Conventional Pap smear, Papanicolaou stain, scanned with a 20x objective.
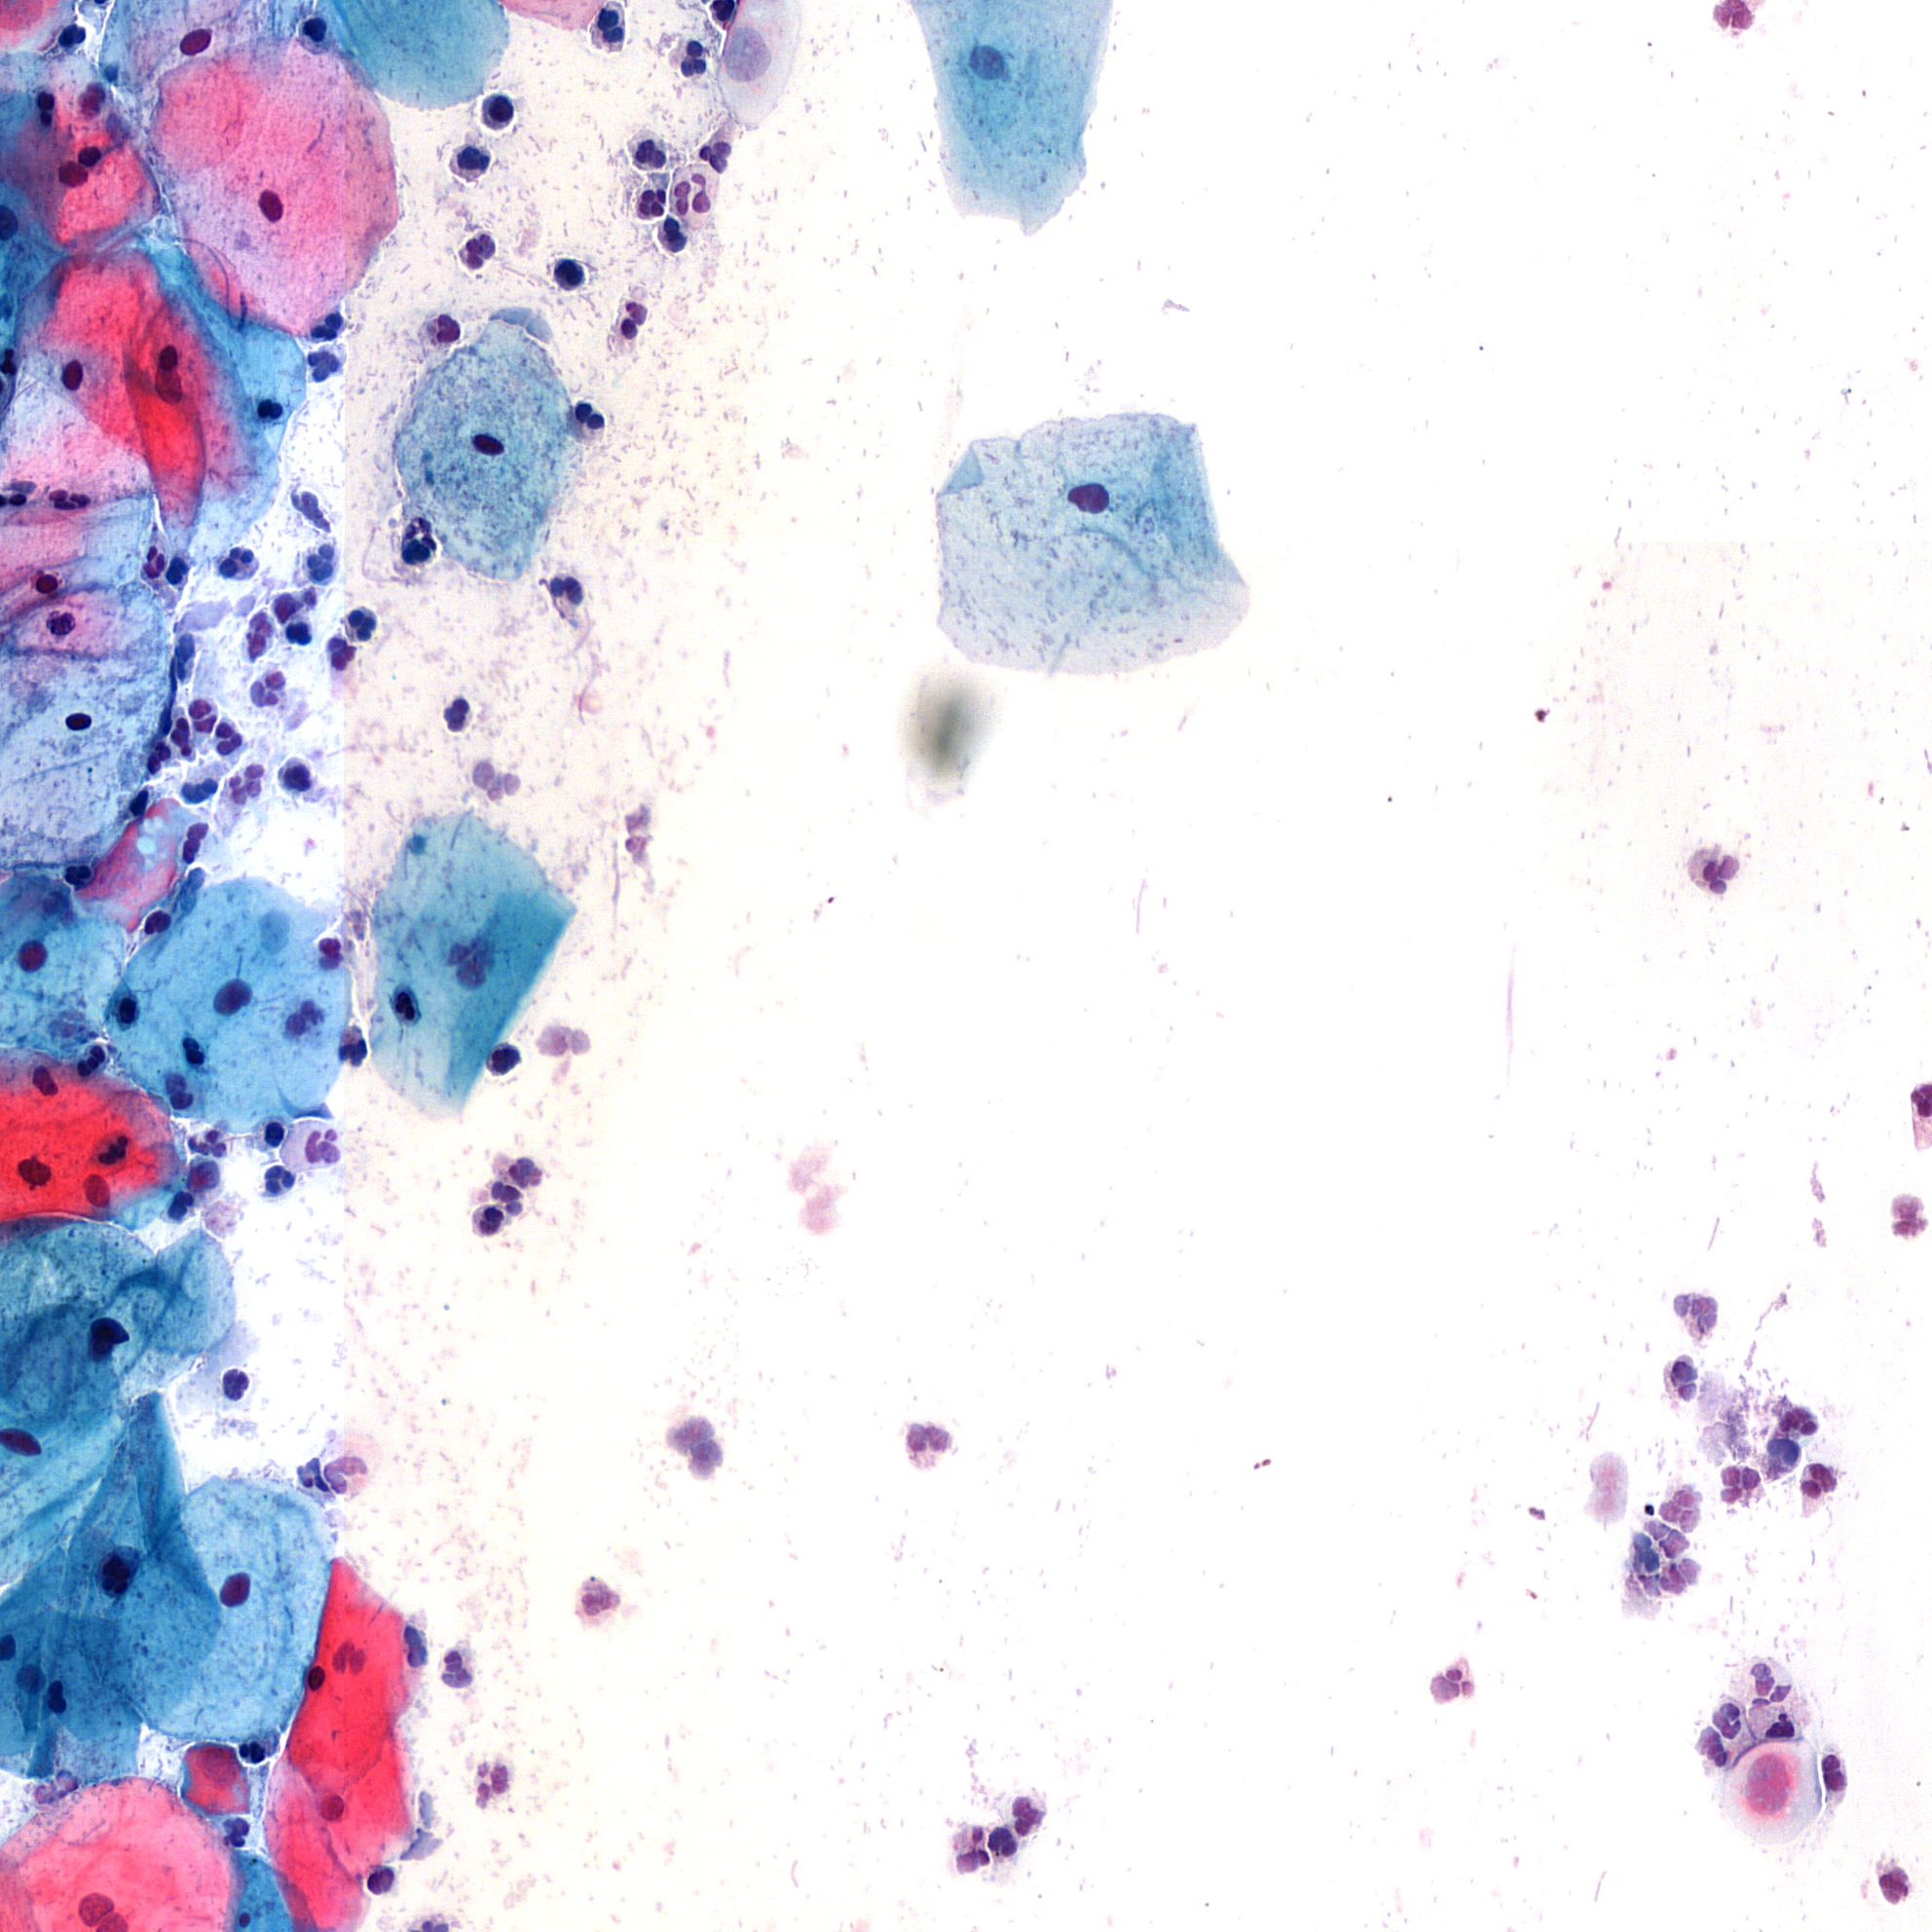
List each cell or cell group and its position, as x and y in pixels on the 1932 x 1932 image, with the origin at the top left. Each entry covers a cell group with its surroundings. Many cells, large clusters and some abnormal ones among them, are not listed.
Epithelial cell abnormality: x=1777, y=1756
Normal, NILM: x=300, y=145; x=1019, y=145; x=165, y=388; x=483, y=445; x=57, y=934; x=464, y=960; x=250, y=1008